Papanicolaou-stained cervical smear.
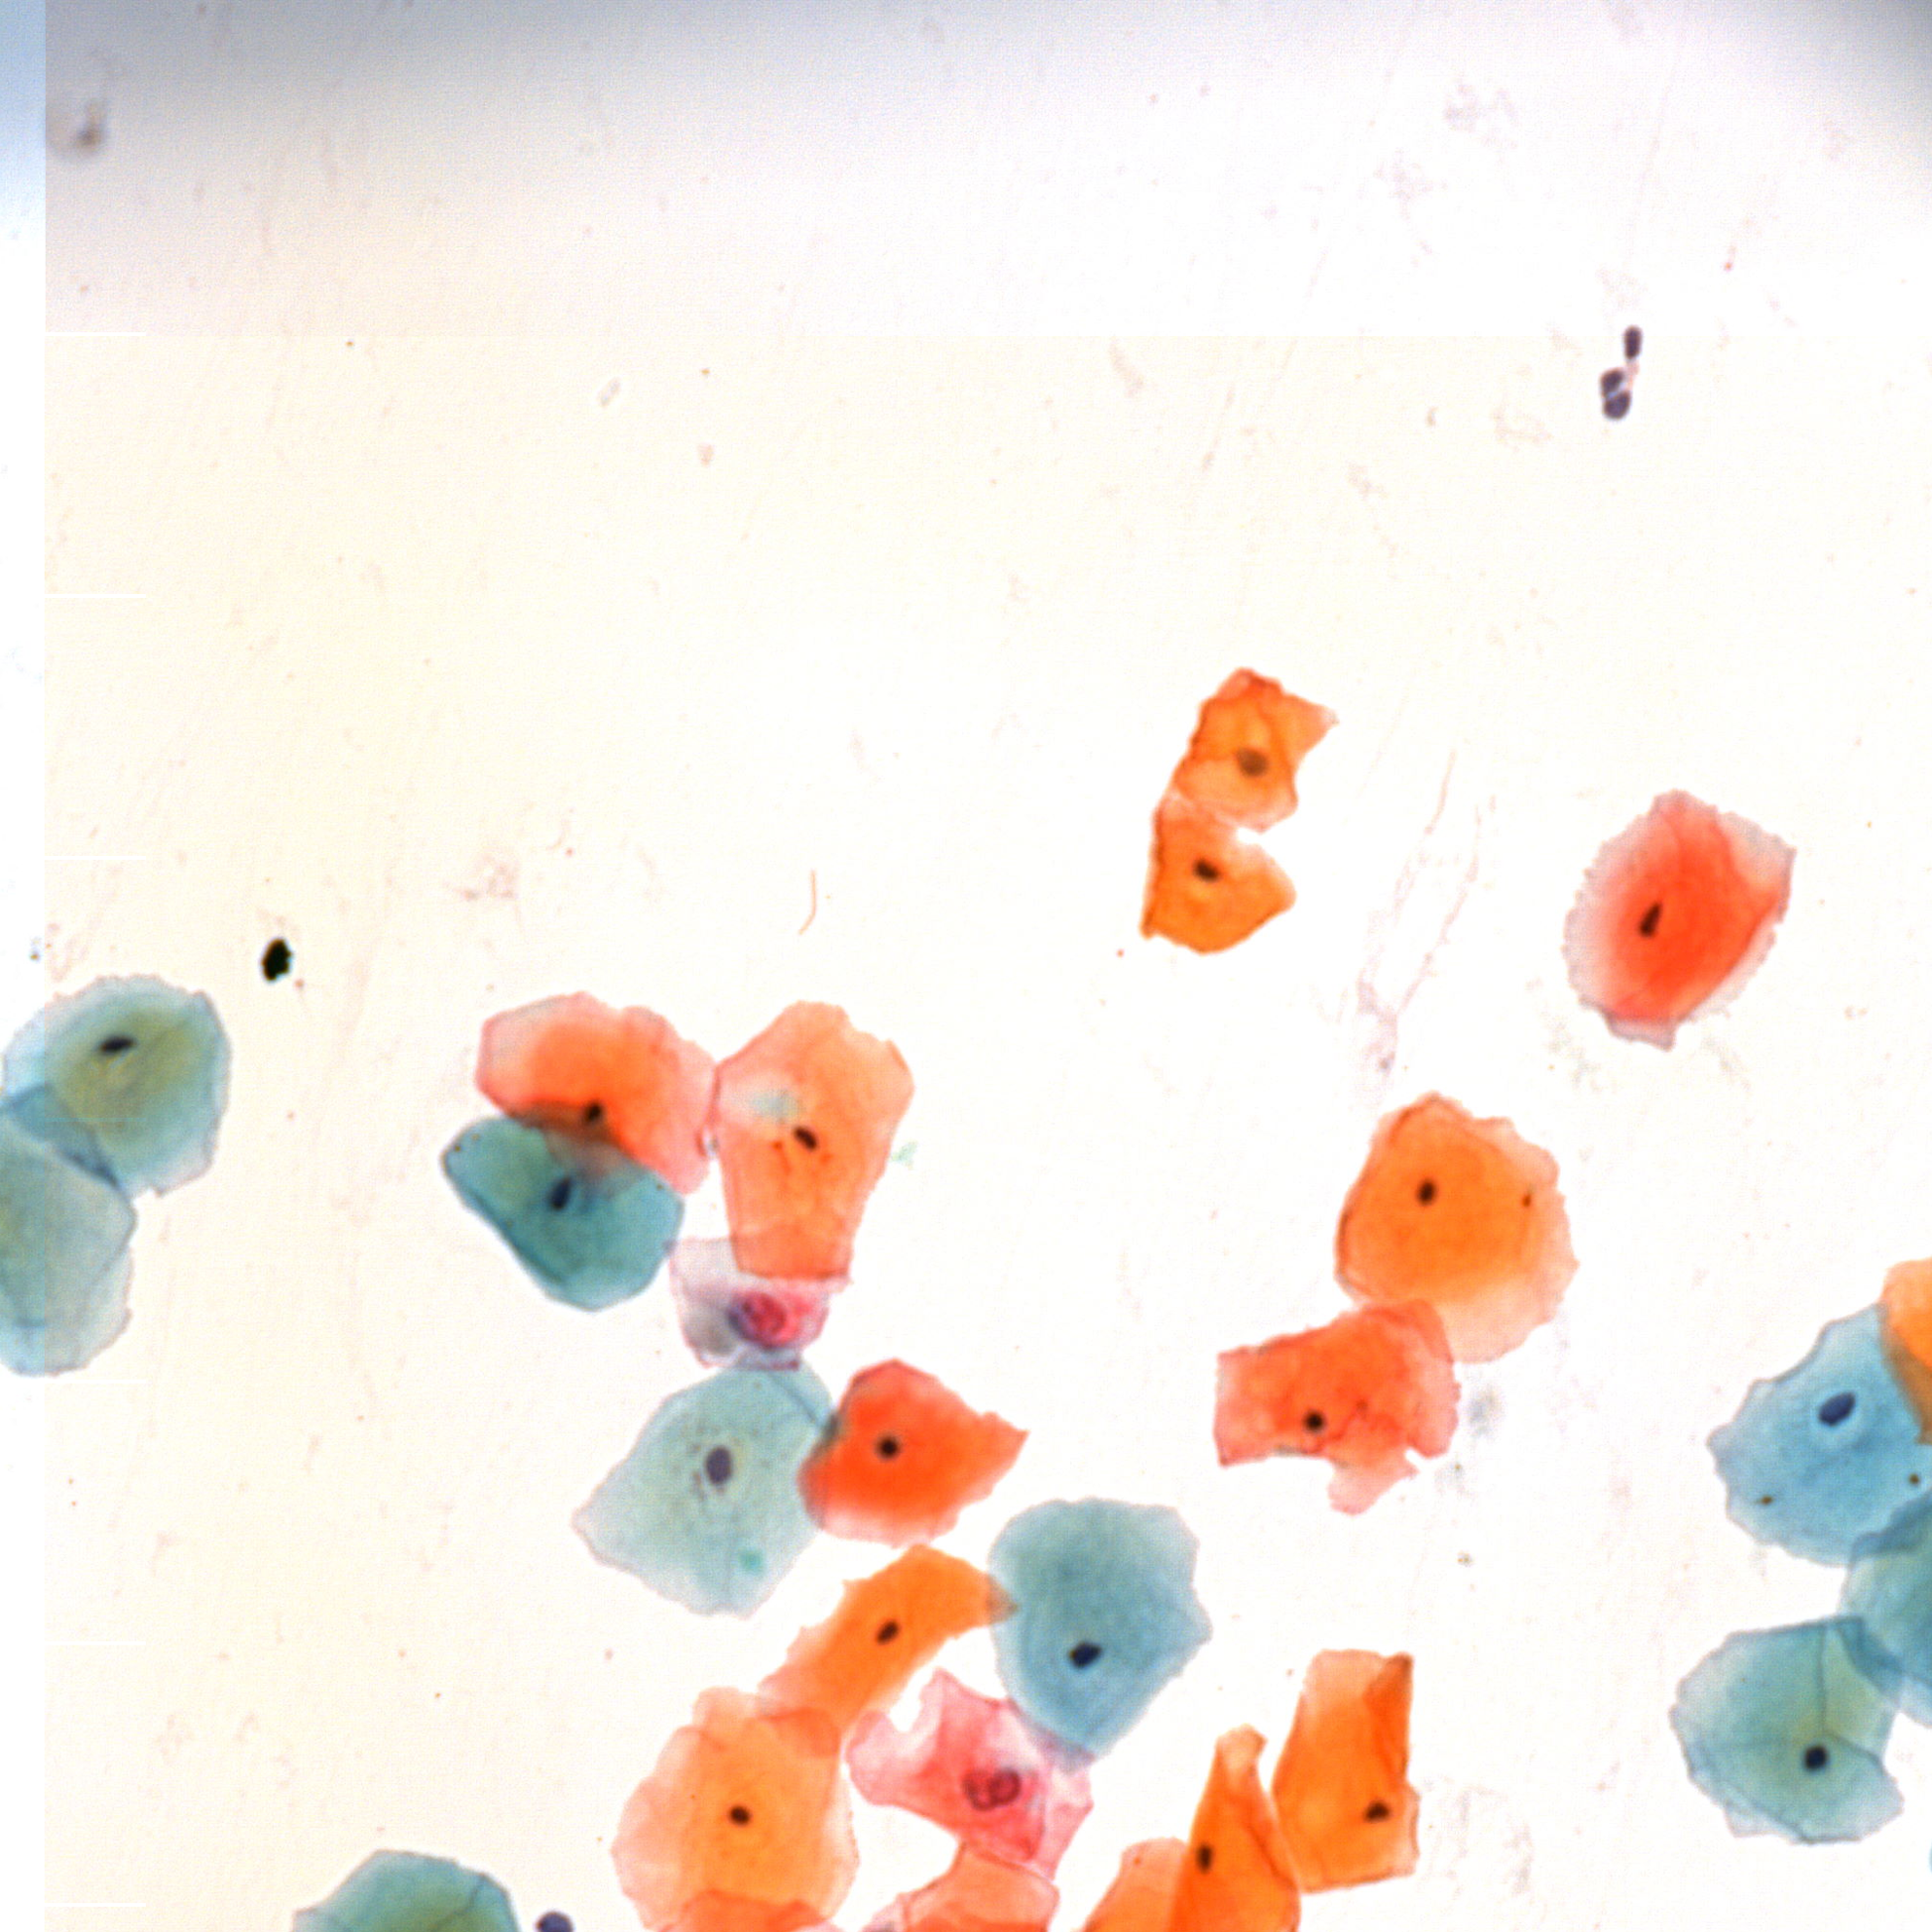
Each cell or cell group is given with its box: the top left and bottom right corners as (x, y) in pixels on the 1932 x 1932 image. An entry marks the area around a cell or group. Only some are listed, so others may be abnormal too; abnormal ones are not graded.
Normal cells (NILM) at (1472, 704), (1886, 1135)
Normal cells (NILM) at (356, 1036), (766, 1401)
Normal cells (NILM) at (548, 1310), (848, 1588)